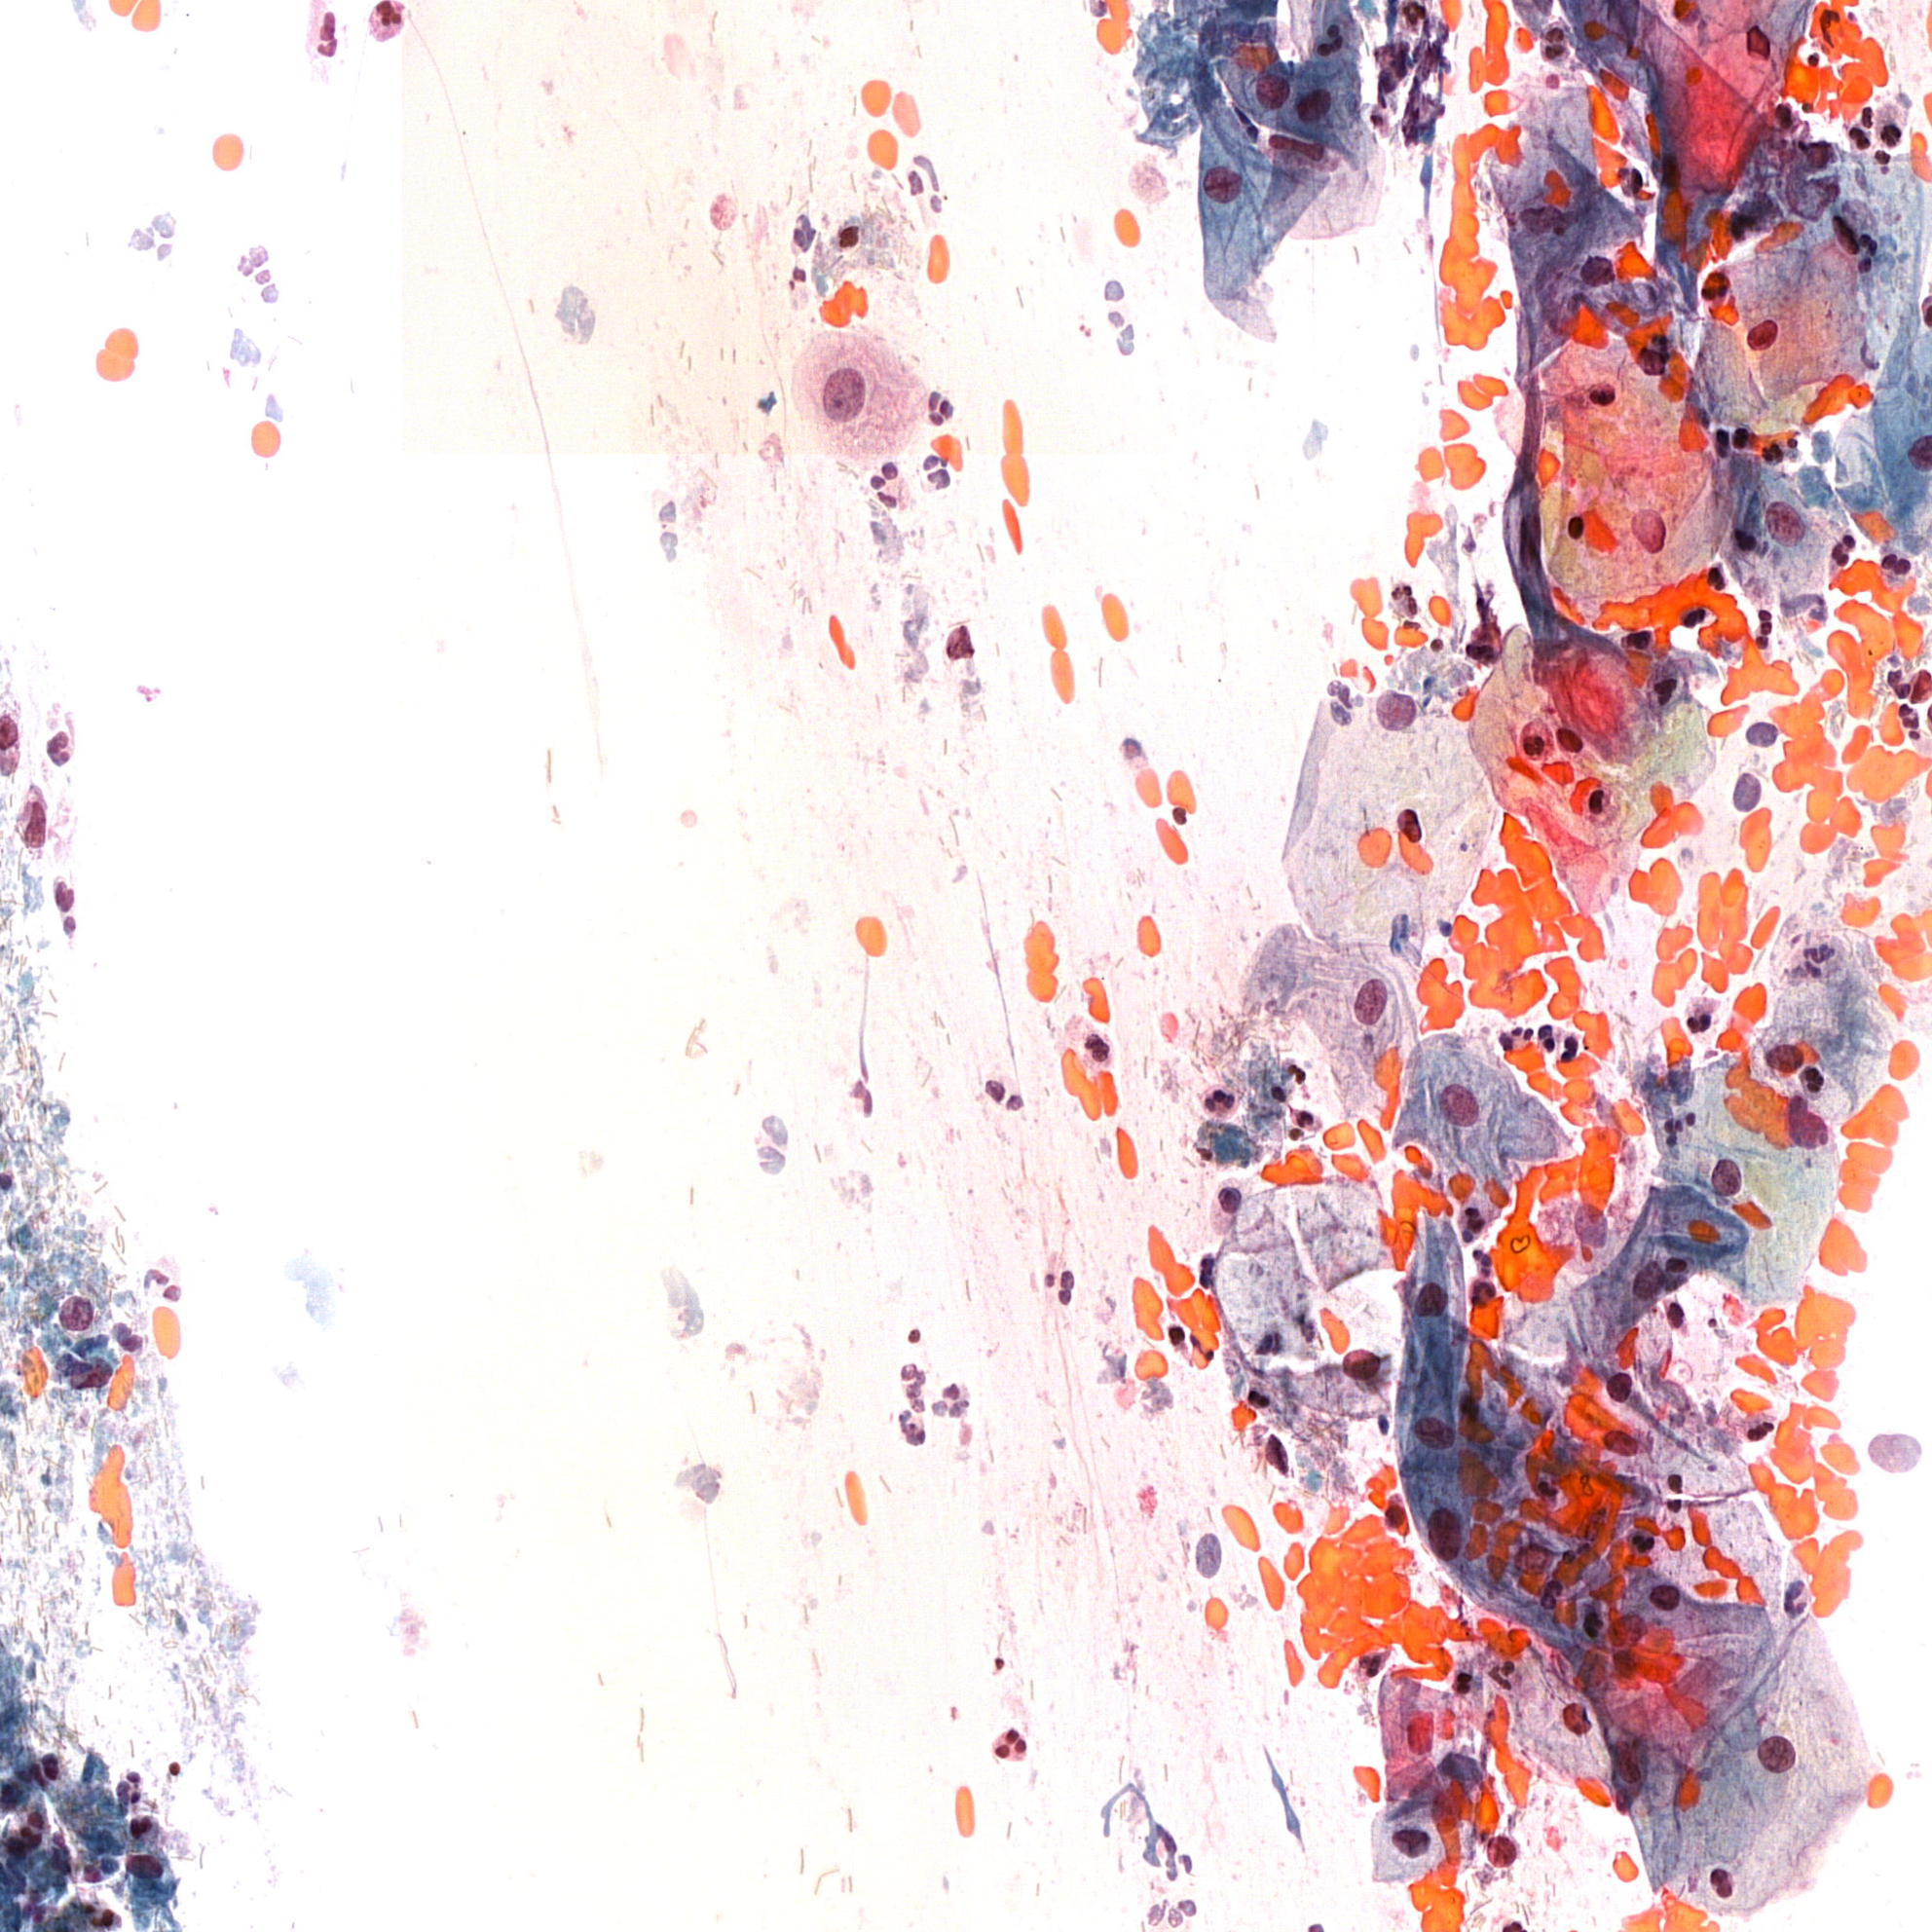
Cervical cytology (conventional smear), Papanicolaou stain.
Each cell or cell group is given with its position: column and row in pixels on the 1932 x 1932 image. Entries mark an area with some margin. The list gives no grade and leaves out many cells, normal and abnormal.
- column 1283, row 191: normal cells (NILM)
- column 1808, row 283: normal cells (NILM)
- column 1906, row 434: not interpretable
- column 1486, row 1101: normal cells (NILM)
- column 1706, row 1732: normal cells (NILM)